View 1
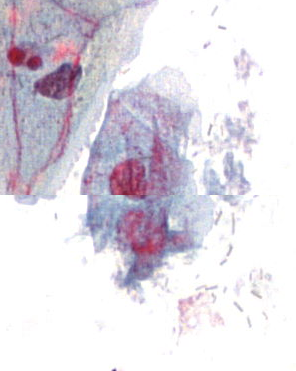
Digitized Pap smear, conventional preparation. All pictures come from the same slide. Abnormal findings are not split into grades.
Screening result: epithelial cell abnormality
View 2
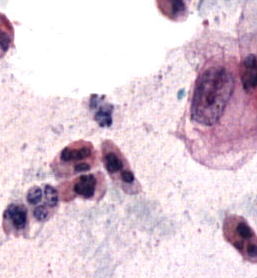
Screening result: epithelial cell abnormality
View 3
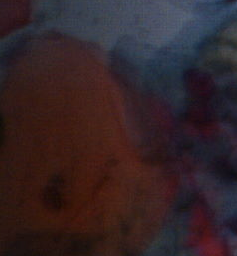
Screening result: not interpretable
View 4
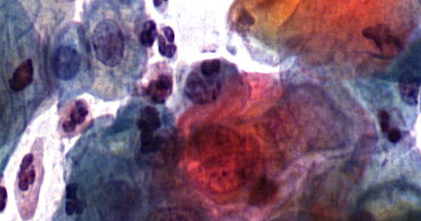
Screening result: epithelial cell abnormality